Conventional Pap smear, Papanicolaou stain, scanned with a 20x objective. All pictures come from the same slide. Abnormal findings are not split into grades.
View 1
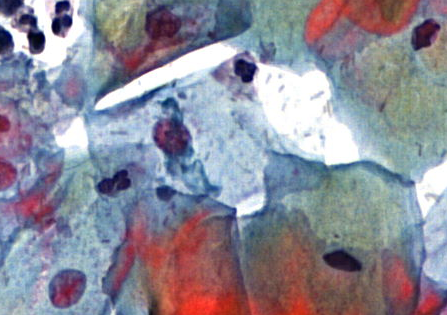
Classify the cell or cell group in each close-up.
Seen here: normal, NILM.
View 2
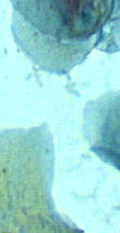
Classified as not interpretable.
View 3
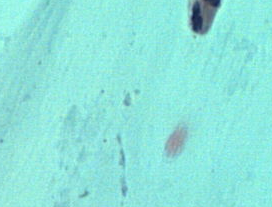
Read as not interpretable.
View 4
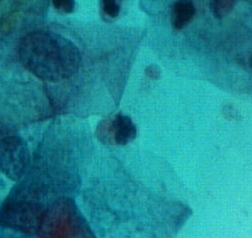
Seen here: epithelial cell abnormality.
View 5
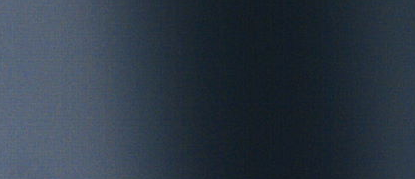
Interpretation: not interpretable.
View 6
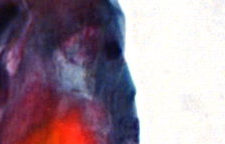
Interpretation: epithelial cell abnormality.